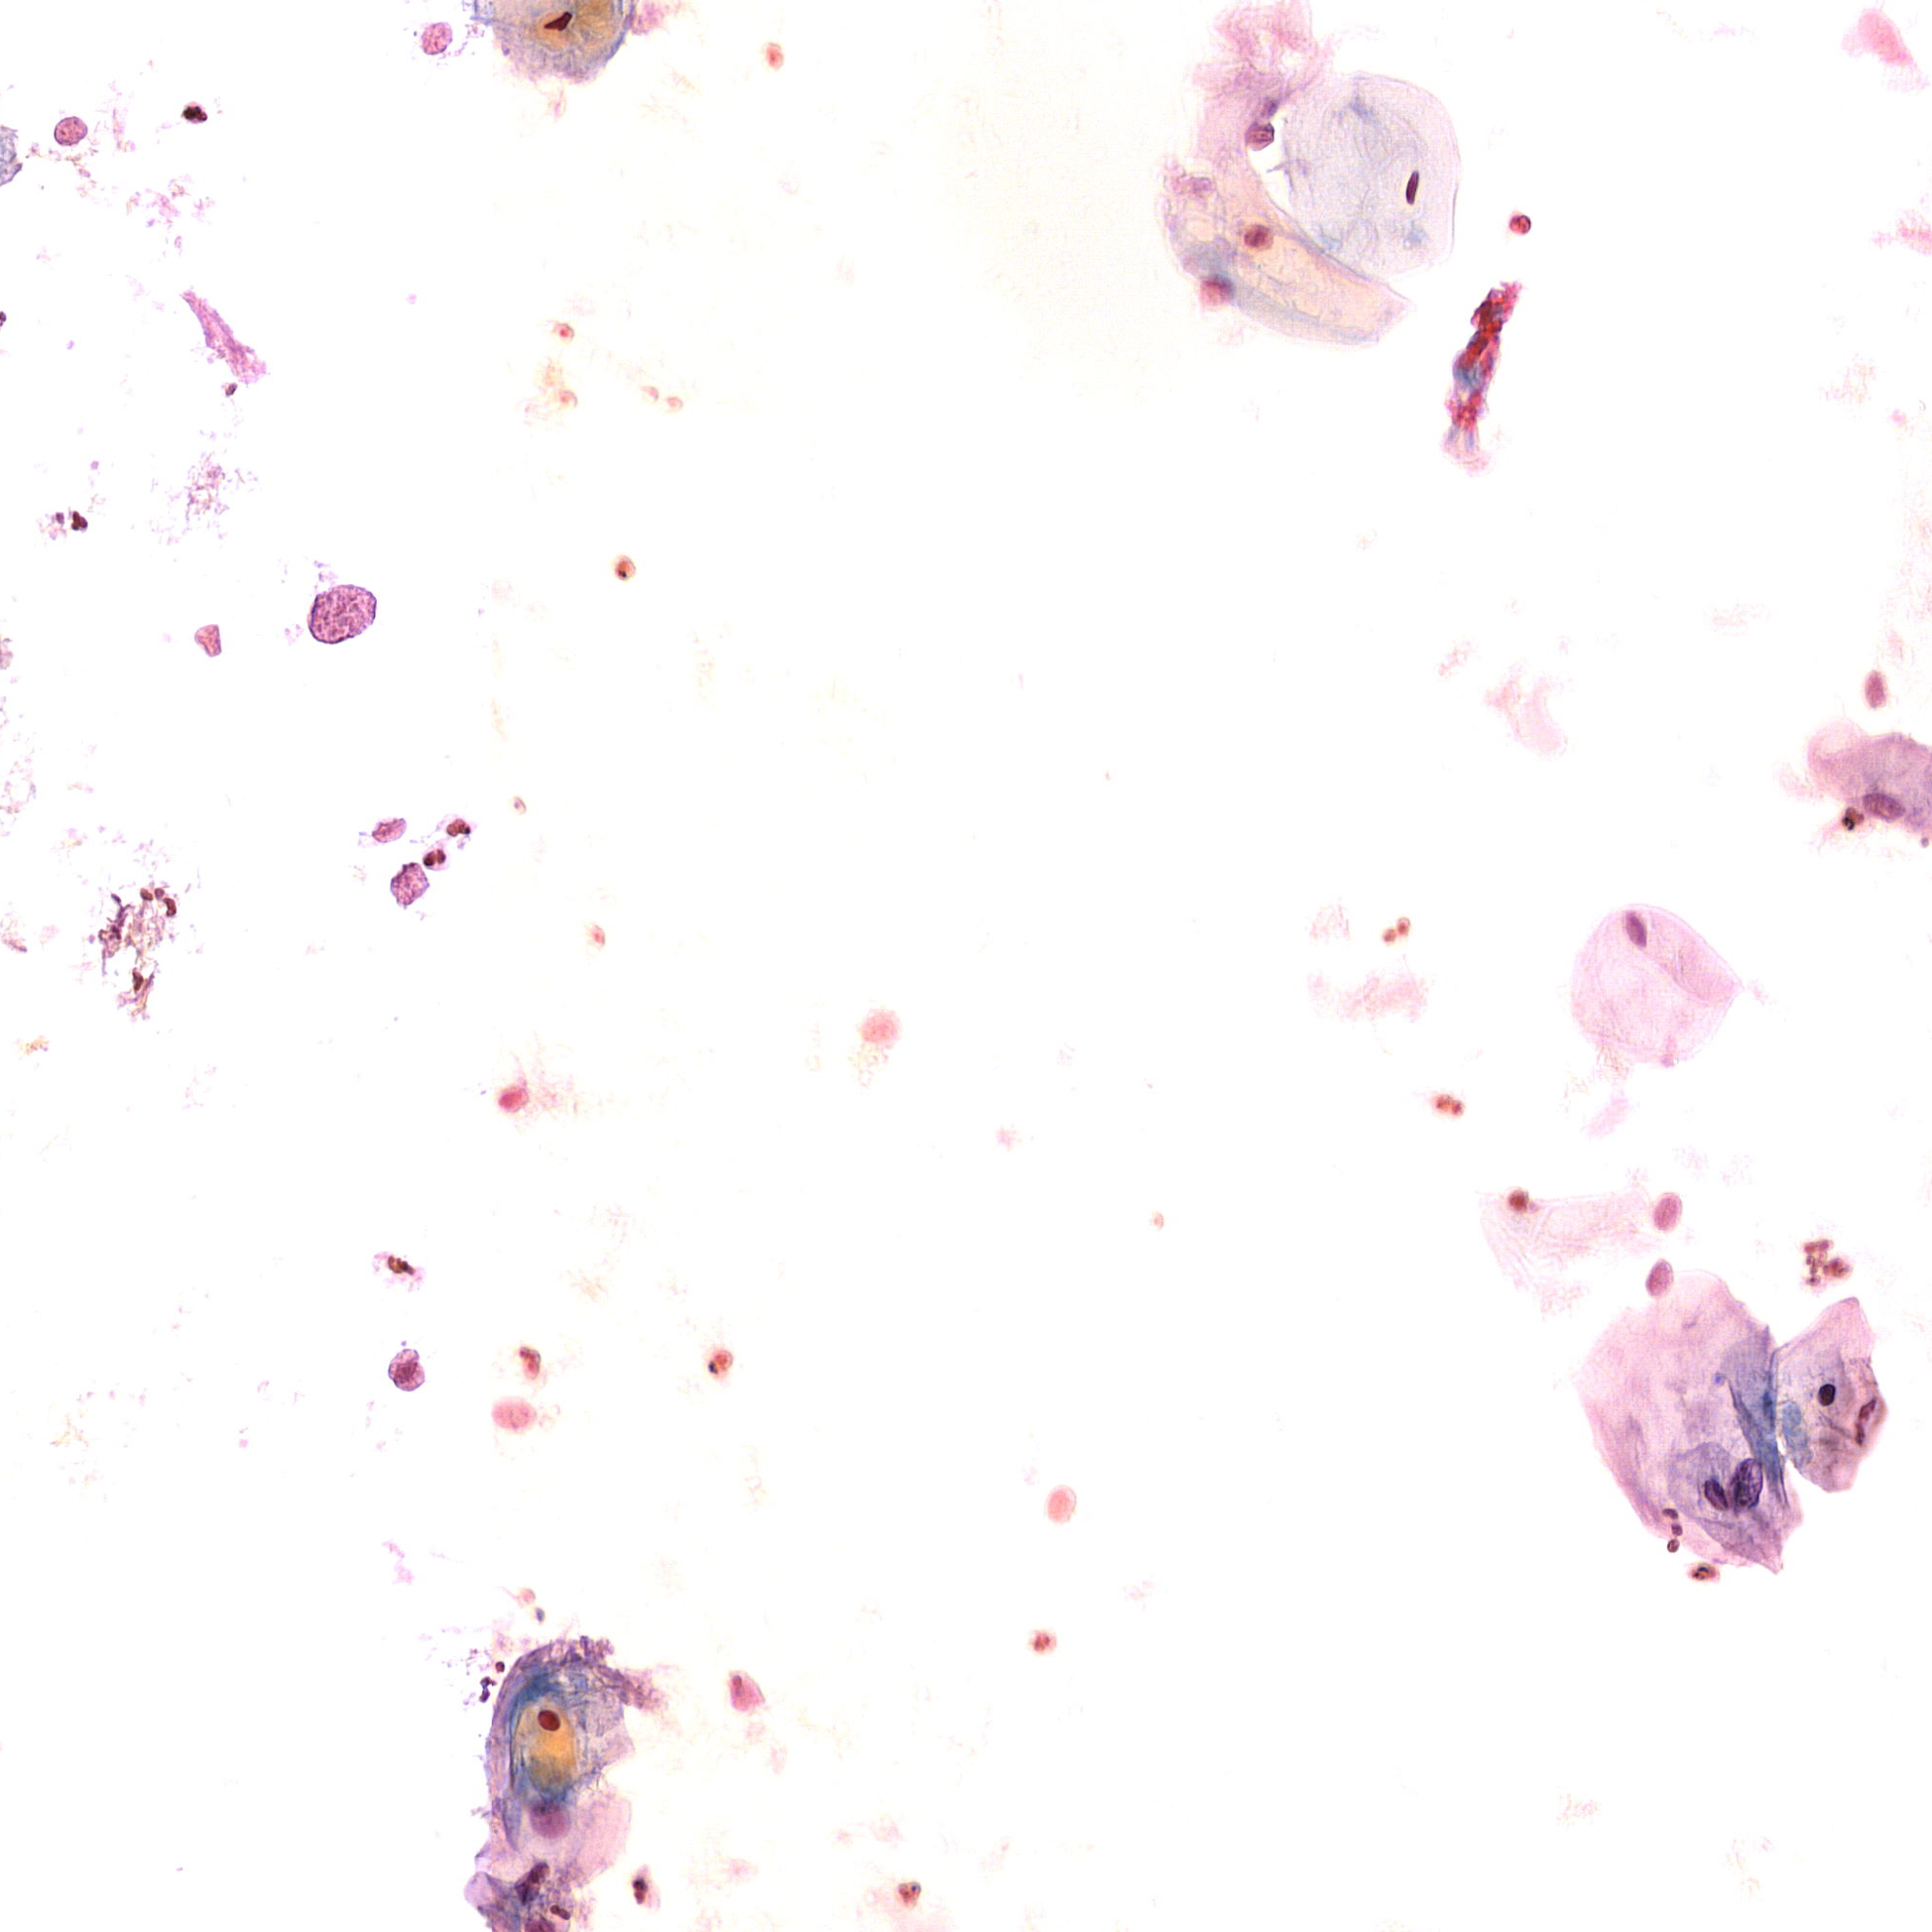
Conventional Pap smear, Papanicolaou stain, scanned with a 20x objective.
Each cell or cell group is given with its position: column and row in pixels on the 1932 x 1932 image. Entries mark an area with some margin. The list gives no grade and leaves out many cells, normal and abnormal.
No epithelial abnormality (NILM): column 560, row 35; column 1882, row 785; column 556, row 1744